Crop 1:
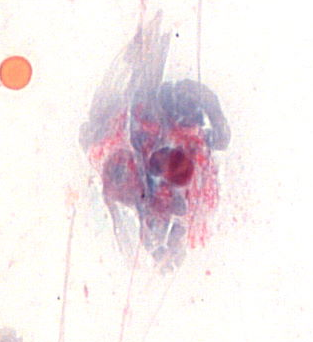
Digitized Pap smear, conventional preparation.
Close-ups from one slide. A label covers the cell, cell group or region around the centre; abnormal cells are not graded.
Screening result: abnormal cells (epithelial cell abnormality)
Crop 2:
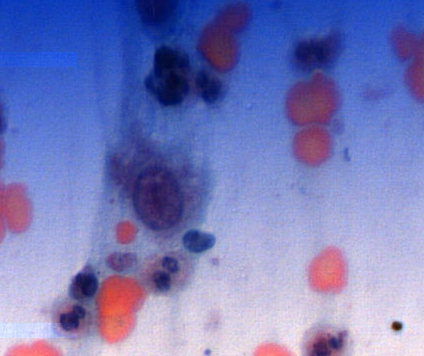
Screening result: abnormal cells (epithelial cell abnormality)
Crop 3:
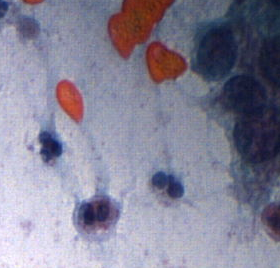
Screening result: abnormal cells (epithelial cell abnormality)
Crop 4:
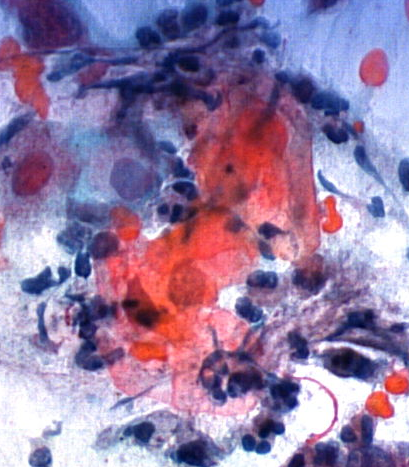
Screening result: abnormal cells (epithelial cell abnormality)